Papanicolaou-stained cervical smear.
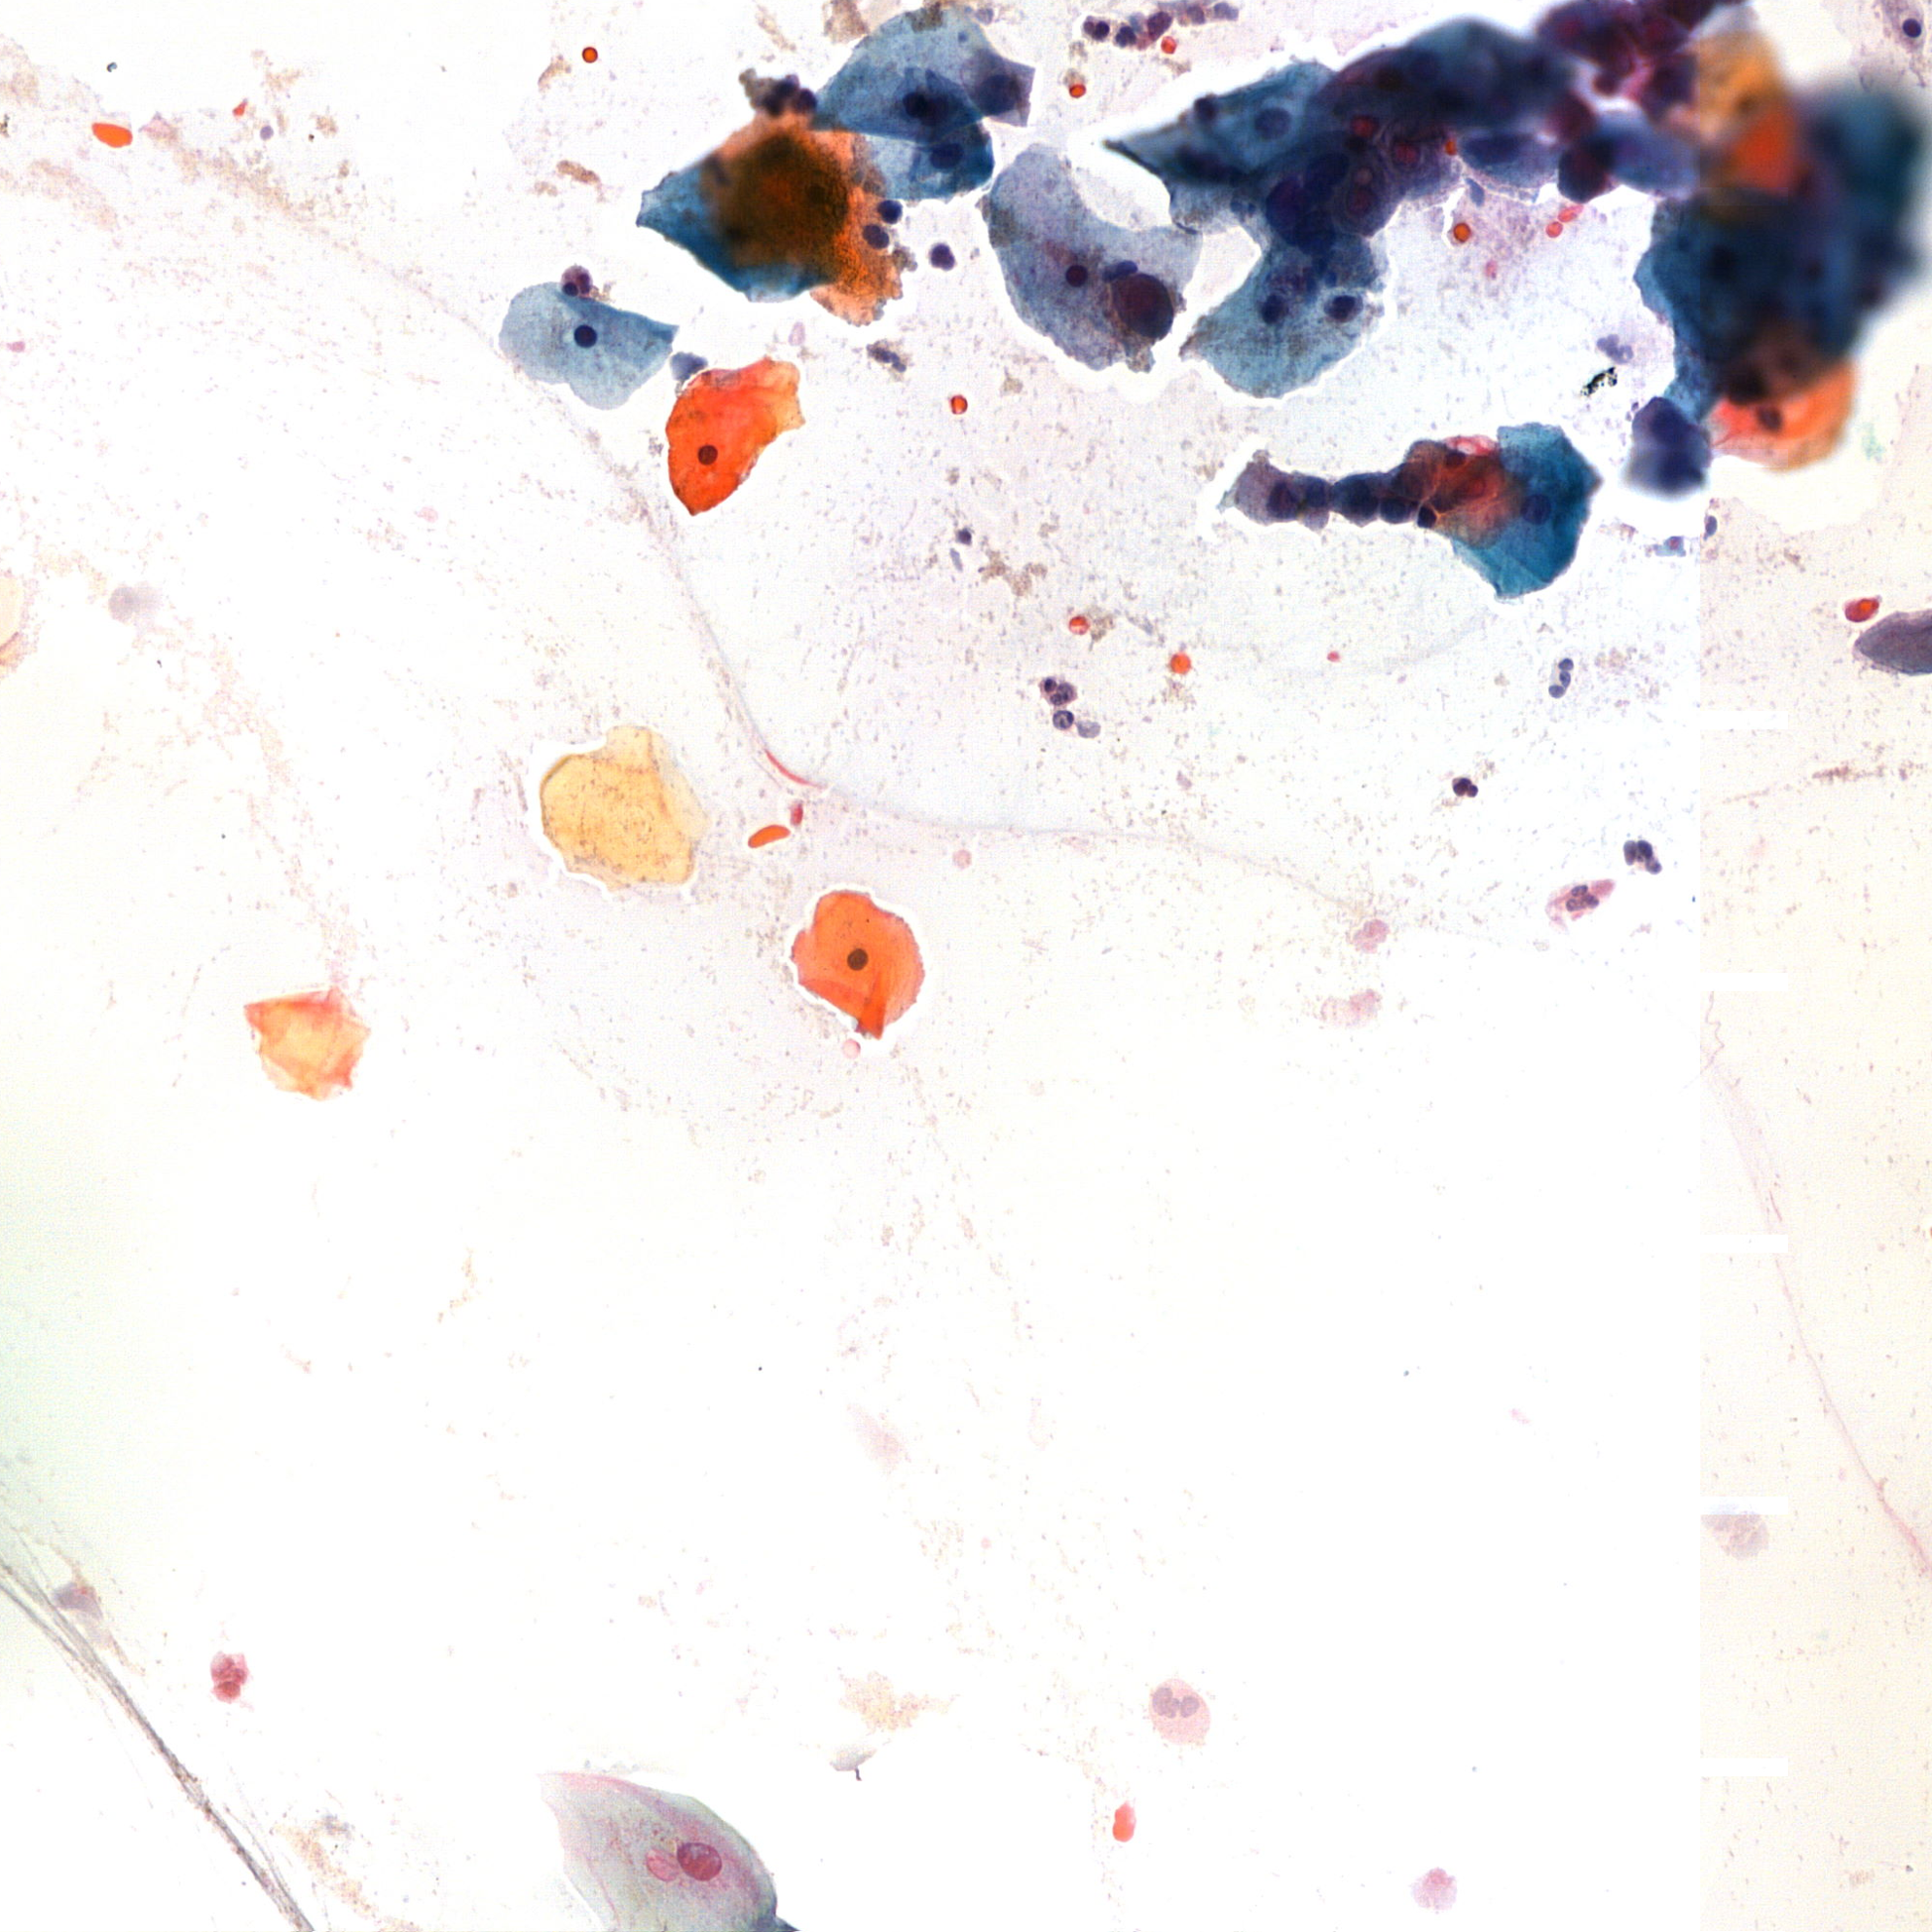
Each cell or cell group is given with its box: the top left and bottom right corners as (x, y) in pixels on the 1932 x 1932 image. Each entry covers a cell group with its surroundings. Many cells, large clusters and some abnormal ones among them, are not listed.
- (913, 57), (1262, 459): no epithelial abnormality (NILM)